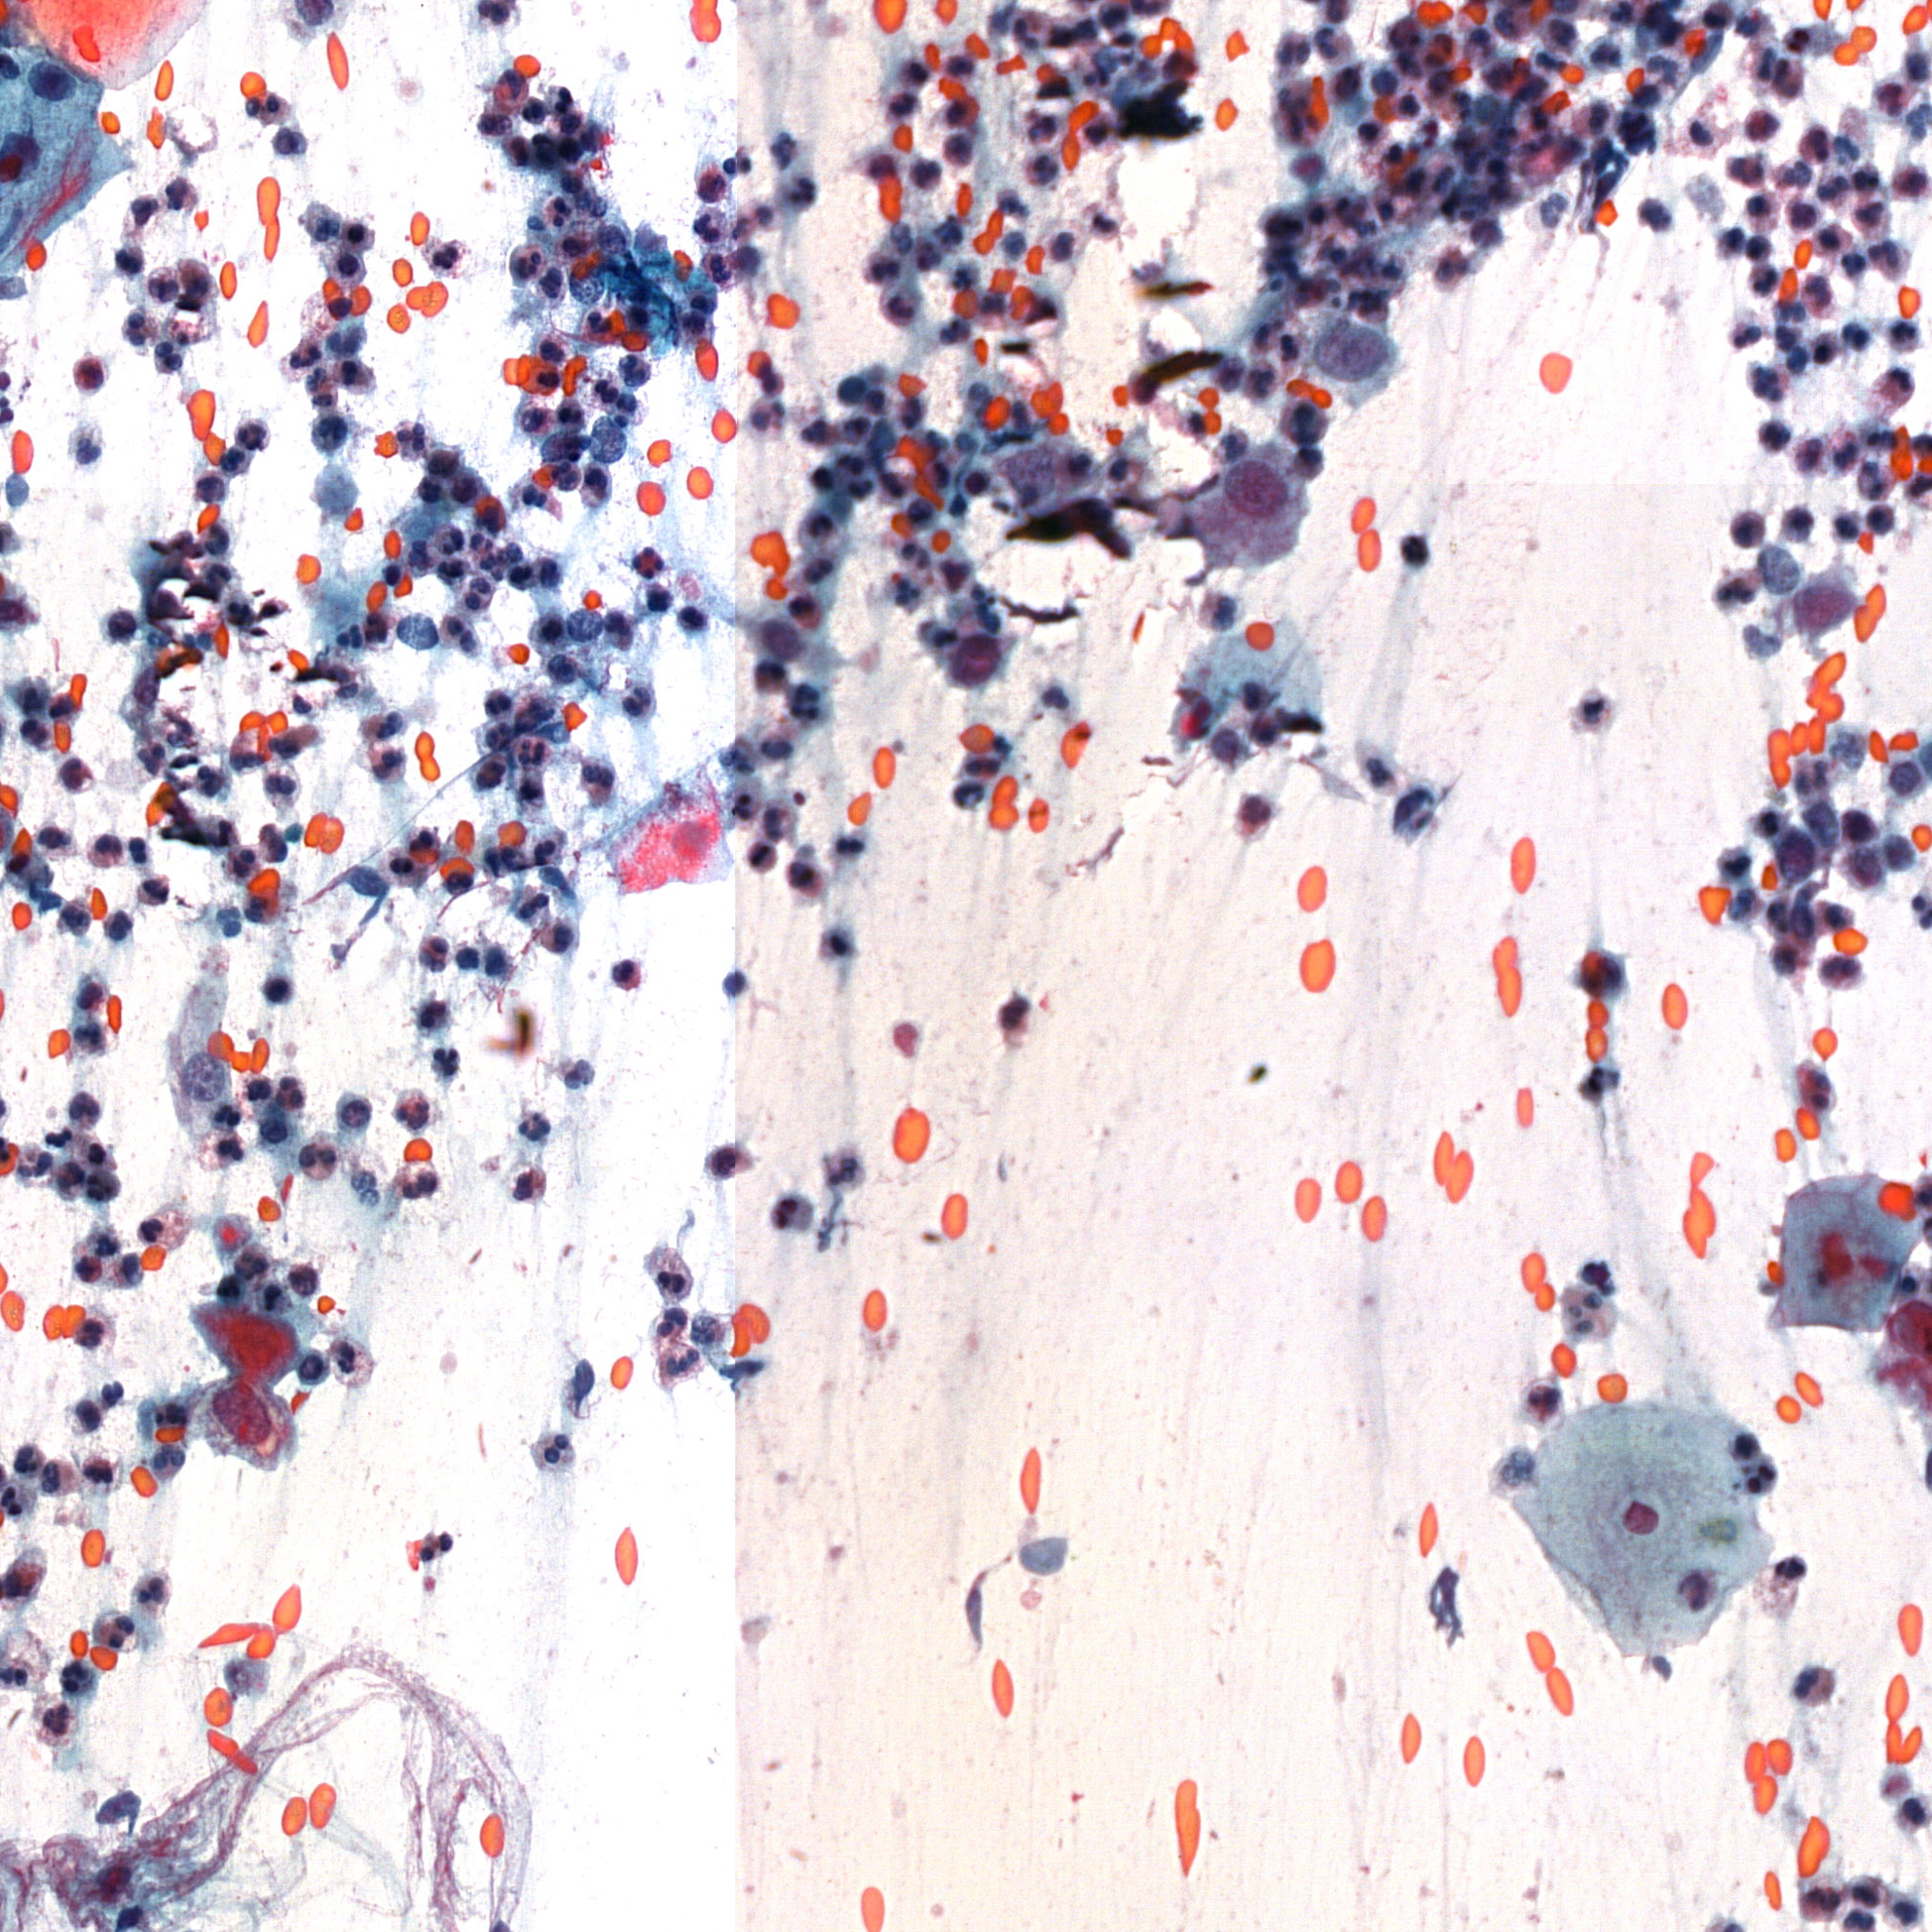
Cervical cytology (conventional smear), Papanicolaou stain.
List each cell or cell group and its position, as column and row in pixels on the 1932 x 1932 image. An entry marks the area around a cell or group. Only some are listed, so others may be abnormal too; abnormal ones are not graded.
1. Abnormal cells (epithelial cell abnormality): column 51, row 19
2. Abnormal cells (epithelial cell abnormality): column 59, row 189
3. Abnormal cells (epithelial cell abnormality): column 974, row 657
4. Normal cells (NILM): column 1635, row 1522